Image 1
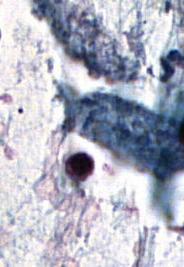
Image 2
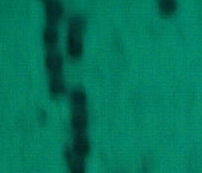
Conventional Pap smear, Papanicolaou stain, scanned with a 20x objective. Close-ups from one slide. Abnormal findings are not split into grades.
Image 1: not suitable for evaluation
Image 2: not suitable for evaluation